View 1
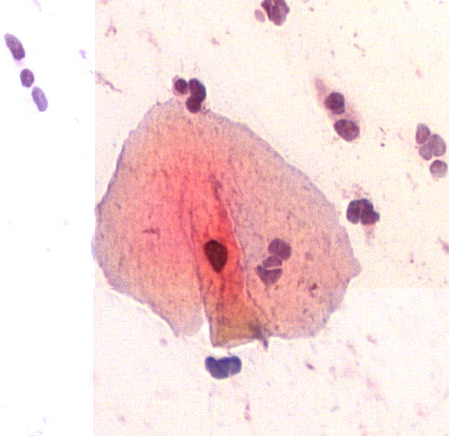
Digitized Pap smear, conventional preparation.
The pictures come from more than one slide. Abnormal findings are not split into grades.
{"screening_result": "normal cells (NILM)"}
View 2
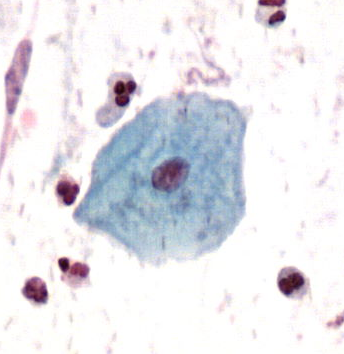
{"screening_result": "normal cells (NILM)"}